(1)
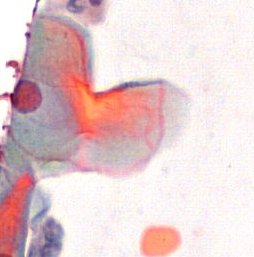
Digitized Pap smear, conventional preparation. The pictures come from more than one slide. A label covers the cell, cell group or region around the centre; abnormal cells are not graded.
Interpretation: no epithelial abnormality (NILM).
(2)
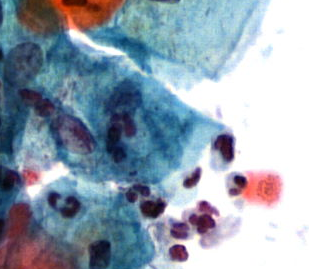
Abnormal epithelial cells.
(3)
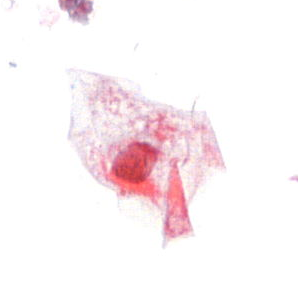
Seen here: abnormal epithelial cells.
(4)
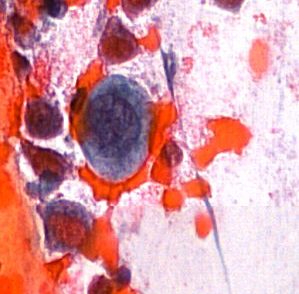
Classified as abnormal epithelial cells.
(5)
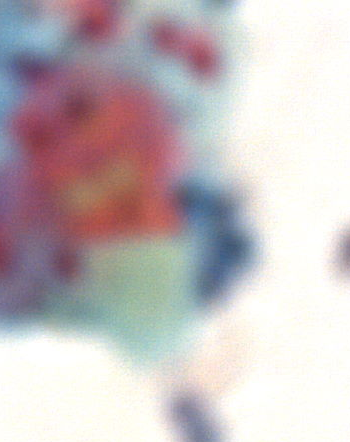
Seen here: not interpretable.